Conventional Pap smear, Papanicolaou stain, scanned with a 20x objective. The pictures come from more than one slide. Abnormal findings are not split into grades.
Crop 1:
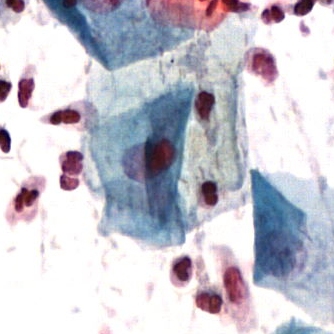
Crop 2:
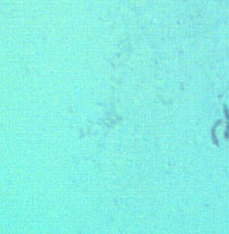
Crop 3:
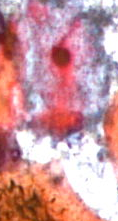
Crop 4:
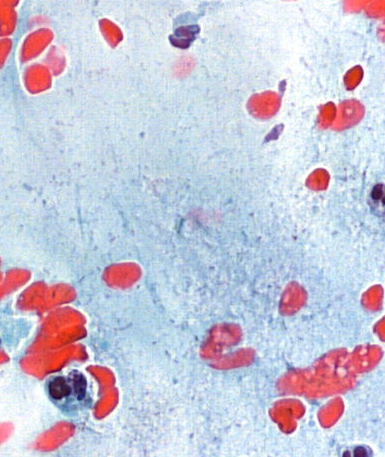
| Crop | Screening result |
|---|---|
| 1 | abnormal cells (epithelial cell abnormality) |
| 2 | unsuitable for assessment |
| 3 | unsuitable for assessment |
| 4 | unsuitable for assessment |